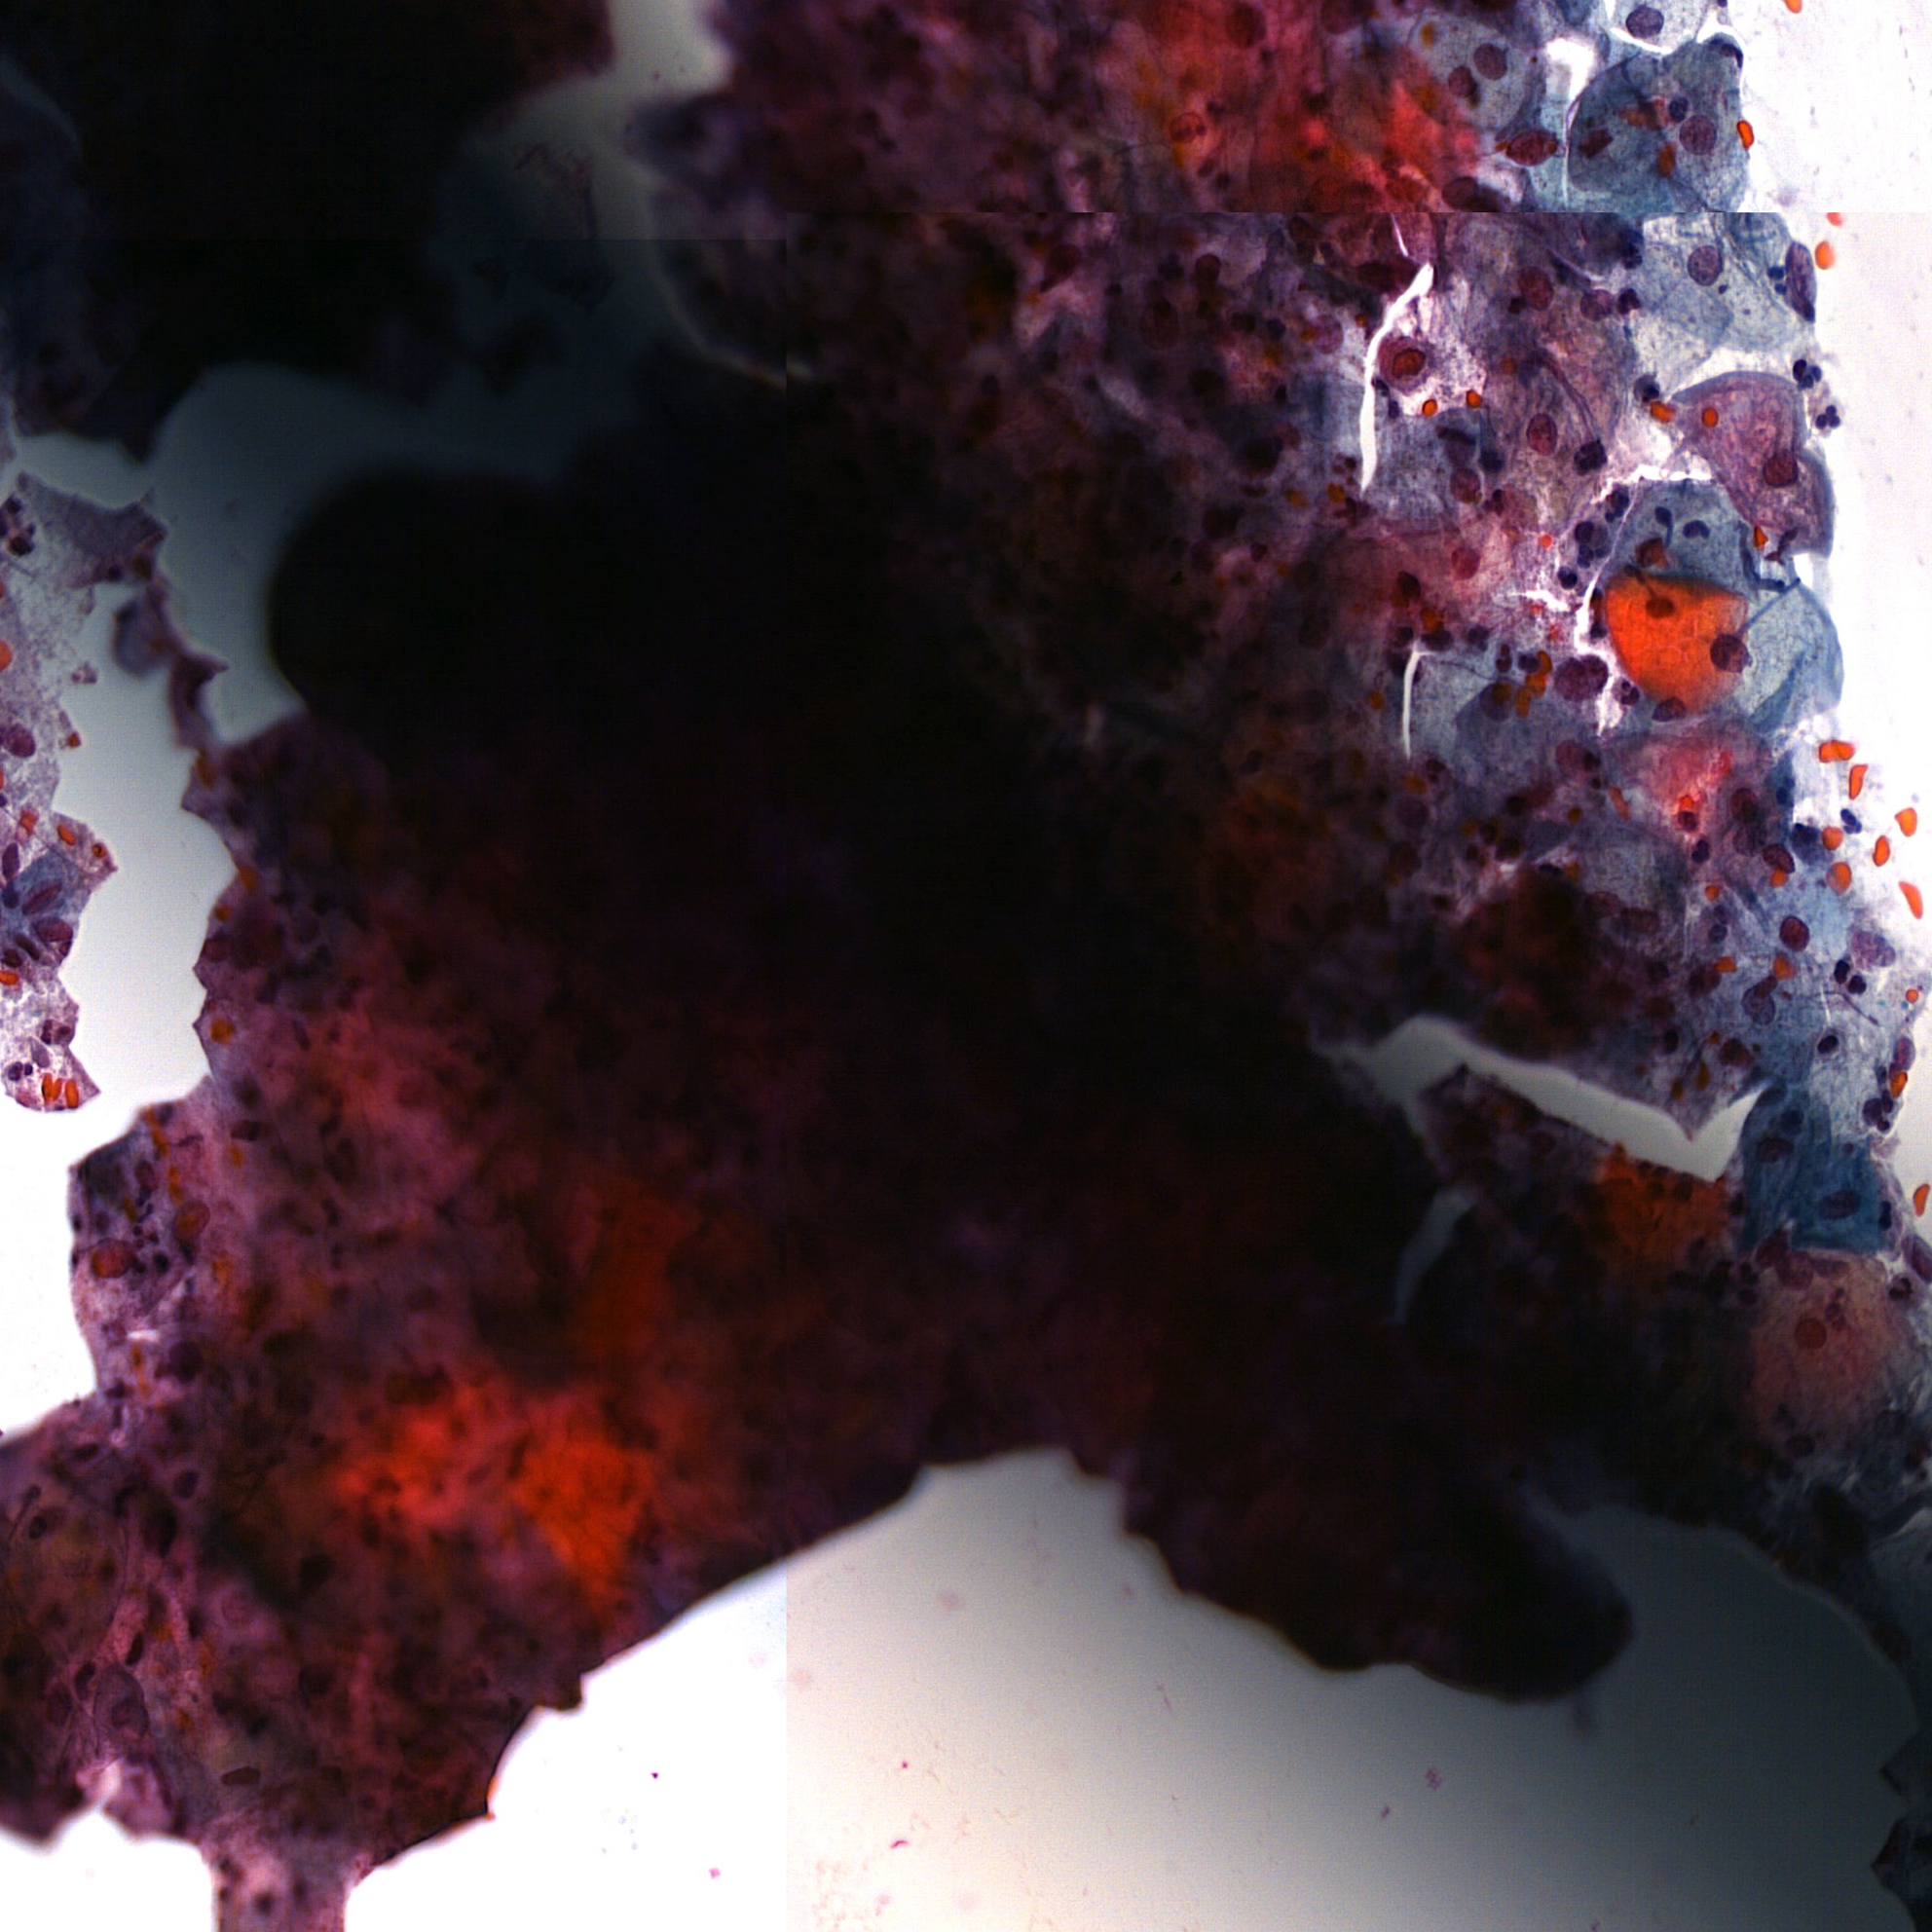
Conventional Pap smear, Papanicolaou stain, scanned with a 20x objective.
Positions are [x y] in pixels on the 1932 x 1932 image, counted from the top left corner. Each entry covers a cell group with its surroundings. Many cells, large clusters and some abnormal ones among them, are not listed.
- [1304 174]: normal cells (NILM)
- [1441 422]: normal cells (NILM)
- [1425 518]: normal cells (NILM)
- [1427 611]: normal cells (NILM)
- [141 1312]: normal cells (NILM)